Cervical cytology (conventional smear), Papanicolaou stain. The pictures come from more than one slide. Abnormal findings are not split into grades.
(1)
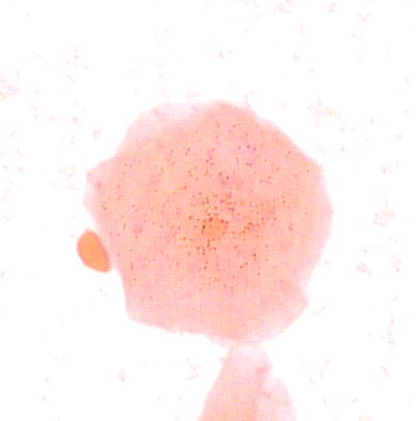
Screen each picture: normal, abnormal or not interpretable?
Seen here: unsuitable for assessment.
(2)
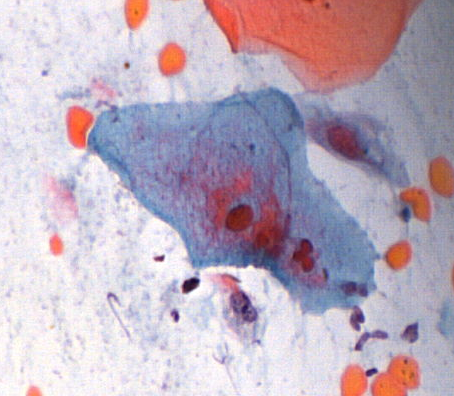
Interpretation: normal cells (NILM).
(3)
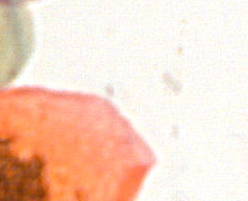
Interpretation: unsuitable for assessment.
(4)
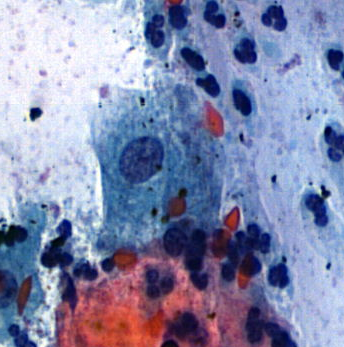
Normal cells (NILM).
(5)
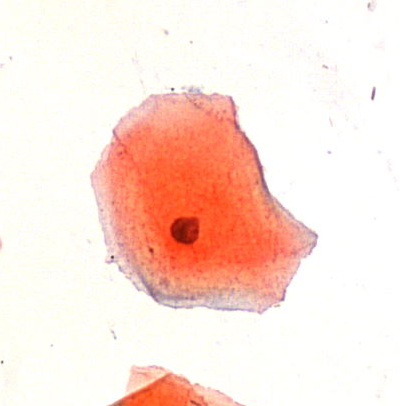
Interpretation: normal cells (NILM).